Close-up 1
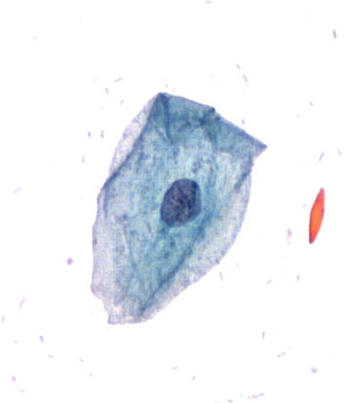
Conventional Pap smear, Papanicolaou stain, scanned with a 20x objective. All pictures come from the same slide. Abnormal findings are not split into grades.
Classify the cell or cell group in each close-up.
Read as no epithelial abnormality (NILM).
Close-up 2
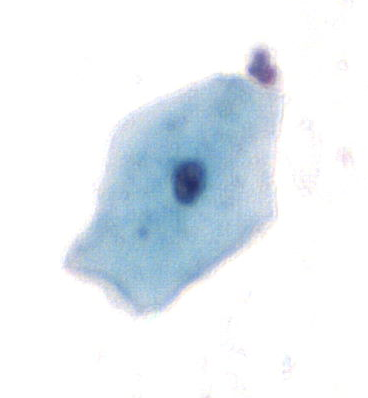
Read as no epithelial abnormality (NILM).
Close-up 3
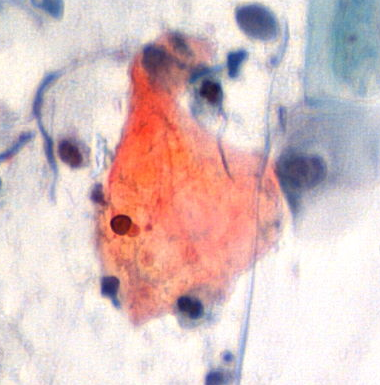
Classified as no epithelial abnormality (NILM).
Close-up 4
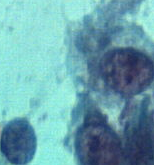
Abnormal epithelial cells.
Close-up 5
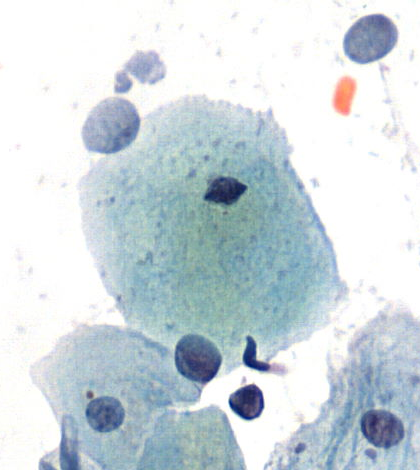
Interpretation: no epithelial abnormality (NILM).